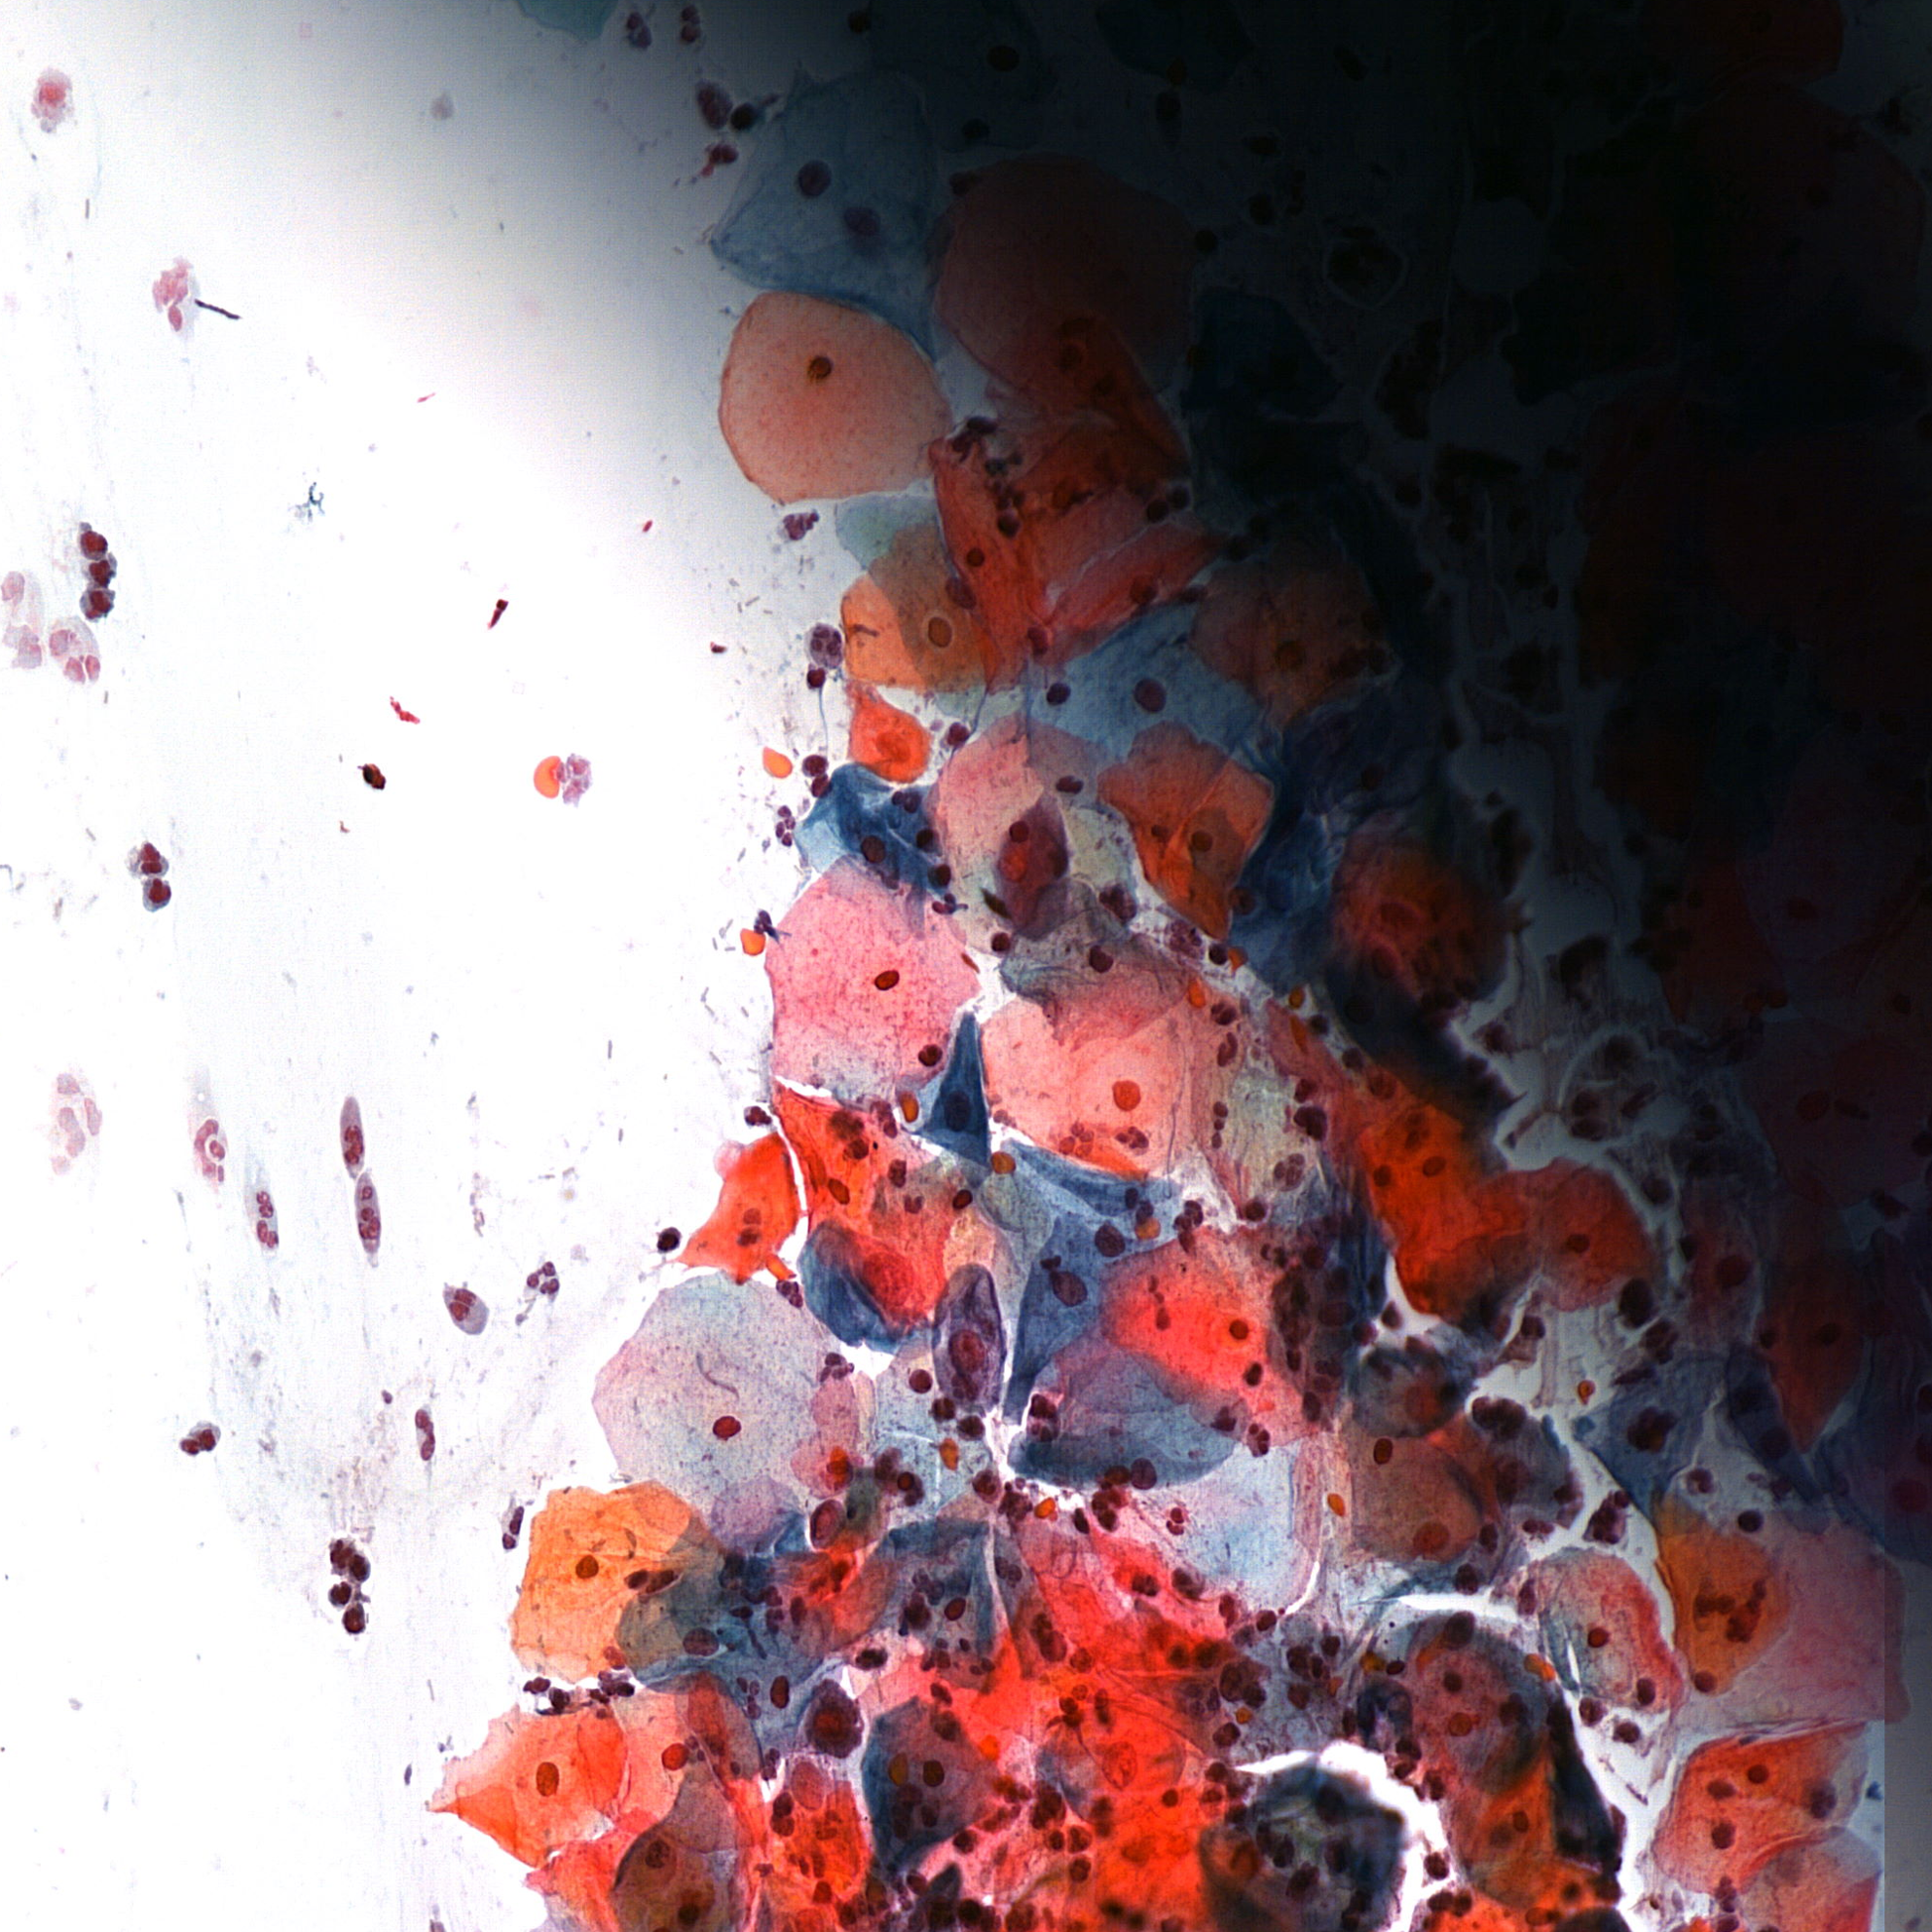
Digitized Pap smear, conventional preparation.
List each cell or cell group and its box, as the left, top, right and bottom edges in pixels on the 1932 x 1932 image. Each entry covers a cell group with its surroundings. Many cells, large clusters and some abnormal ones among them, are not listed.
No epithelial abnormality (NILM) at left=945, top=1223, right=1328, bottom=1574